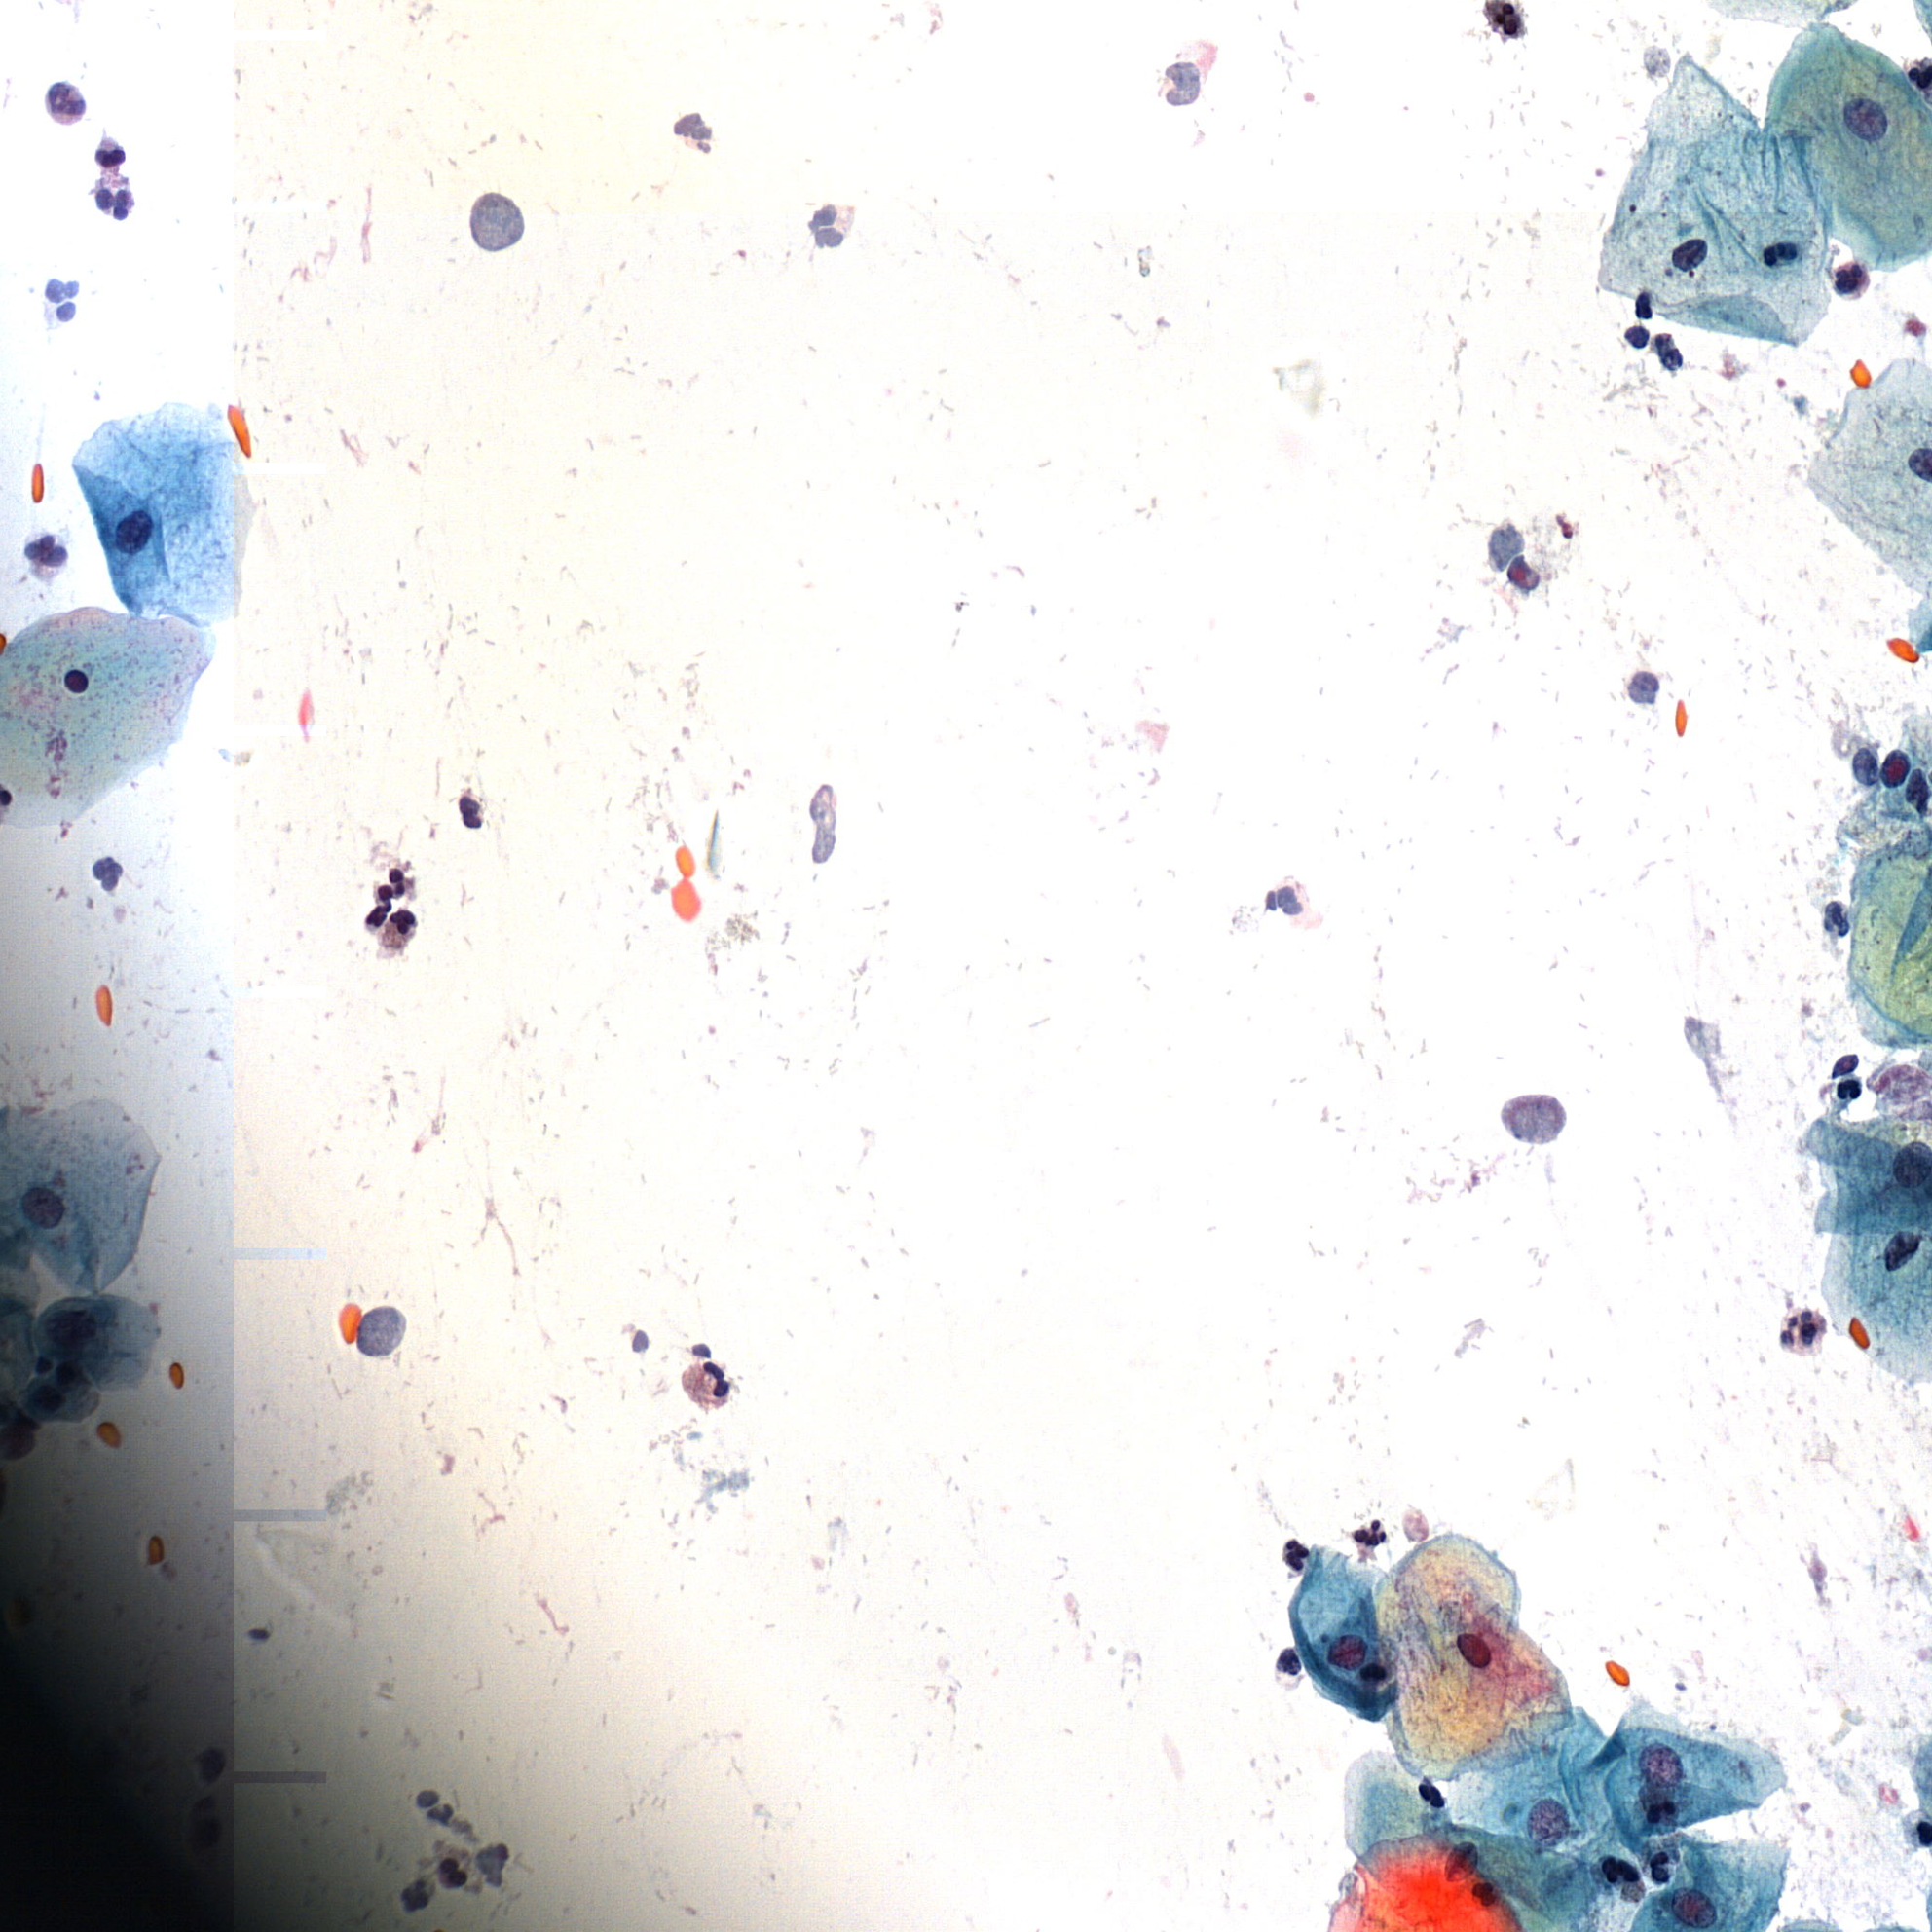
Digitized Pap smear, conventional preparation.
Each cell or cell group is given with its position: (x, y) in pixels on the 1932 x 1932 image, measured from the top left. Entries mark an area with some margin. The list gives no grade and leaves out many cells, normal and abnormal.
Abnormal epithelial cells: (1695, 1890)
Normal cells (NILM): (1832, 181); (1712, 257); (59, 1186); (1879, 1263)